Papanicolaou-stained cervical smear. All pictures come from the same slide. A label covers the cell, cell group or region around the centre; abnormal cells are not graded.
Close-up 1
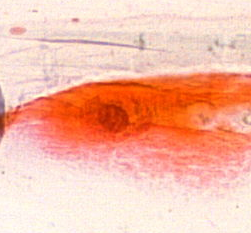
Negative for intraepithelial lesion or malignancy (NILM).
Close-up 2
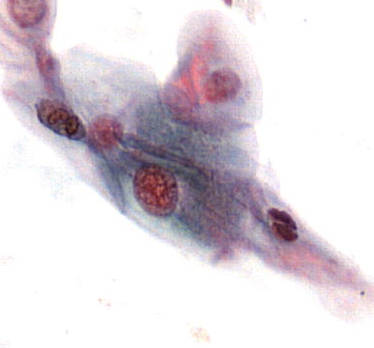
Read as abnormal epithelial cells.